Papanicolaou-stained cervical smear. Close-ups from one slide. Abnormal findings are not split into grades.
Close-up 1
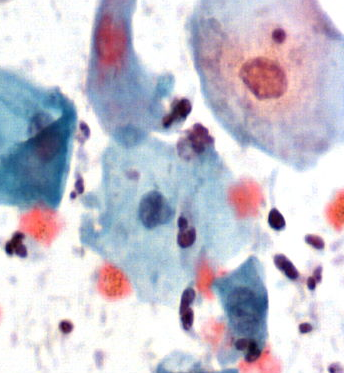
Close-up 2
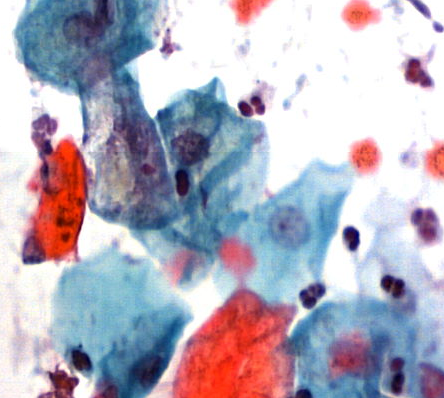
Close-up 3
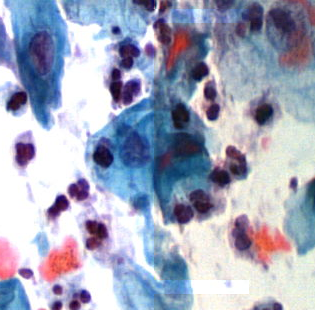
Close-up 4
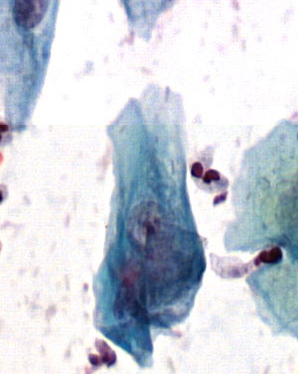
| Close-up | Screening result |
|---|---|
| 1 | no epithelial abnormality (NILM) |
| 2 | no epithelial abnormality (NILM) |
| 3 | epithelial cell abnormality |
| 4 | epithelial cell abnormality |